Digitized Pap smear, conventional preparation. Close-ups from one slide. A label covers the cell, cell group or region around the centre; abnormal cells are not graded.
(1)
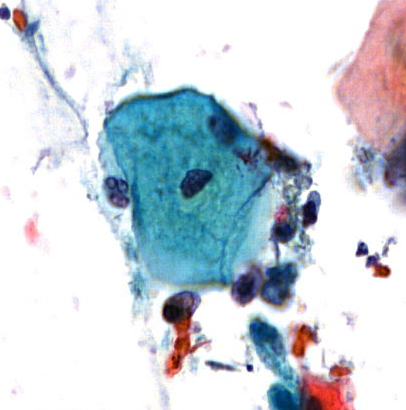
Negative for intraepithelial lesion or malignancy (NILM).
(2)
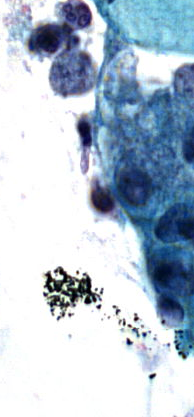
Seen here: negative for intraepithelial lesion or malignancy (NILM).
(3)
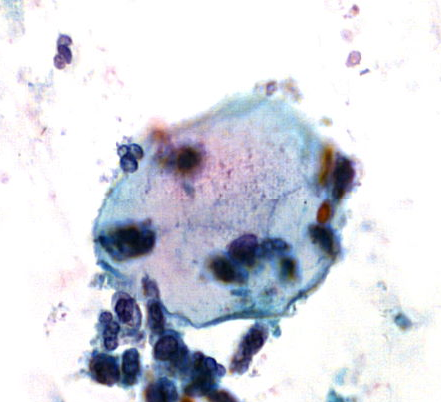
Negative for intraepithelial lesion or malignancy (NILM).